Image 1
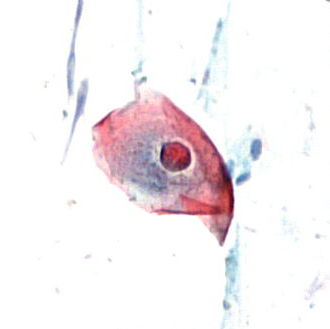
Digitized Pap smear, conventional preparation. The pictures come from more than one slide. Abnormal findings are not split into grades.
Negative for intraepithelial lesion or malignancy (NILM).
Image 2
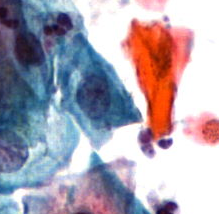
Classified as abnormal cells (epithelial cell abnormality).
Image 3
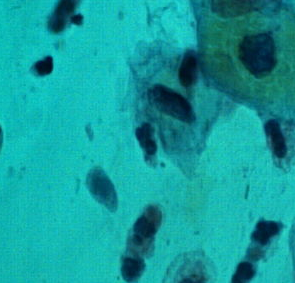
Interpretation: abnormal cells (epithelial cell abnormality).
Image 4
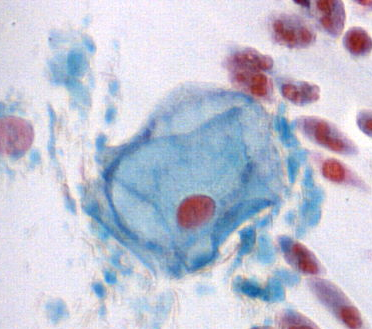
Seen here: negative for intraepithelial lesion or malignancy (NILM).
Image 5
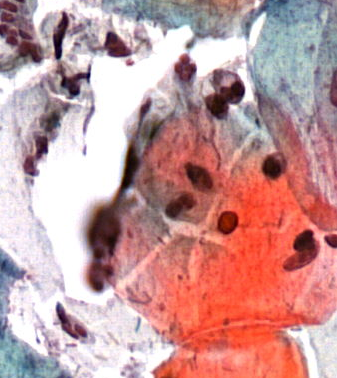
Interpretation: negative for intraepithelial lesion or malignancy (NILM).